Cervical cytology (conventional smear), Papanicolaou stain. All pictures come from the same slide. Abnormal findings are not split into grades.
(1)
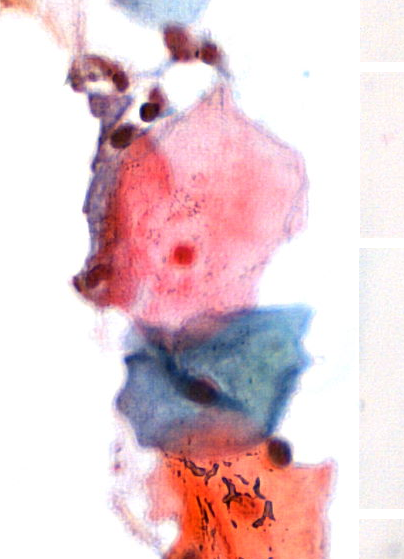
Interpretation: not suitable for evaluation.
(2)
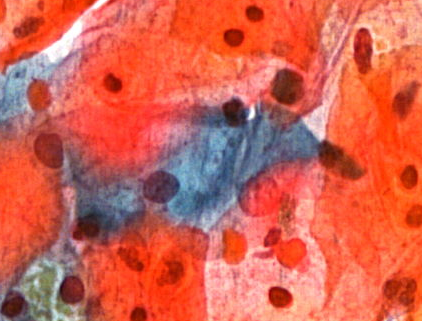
Classified as normal, NILM.
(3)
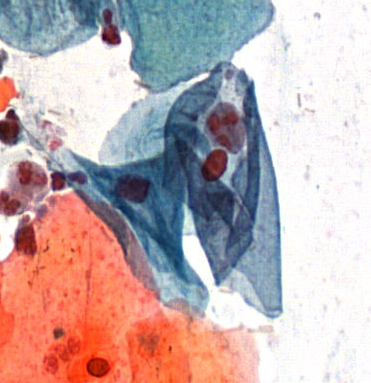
Seen here: normal, NILM.
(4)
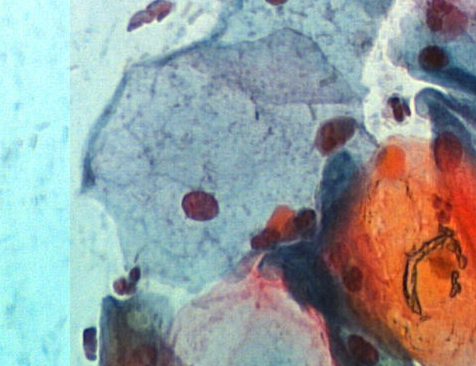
Read as normal, NILM.
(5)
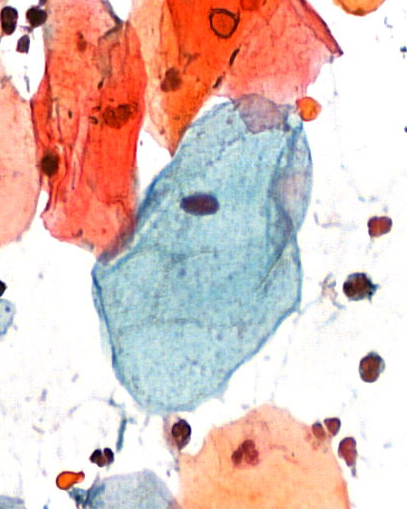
Read as normal, NILM.
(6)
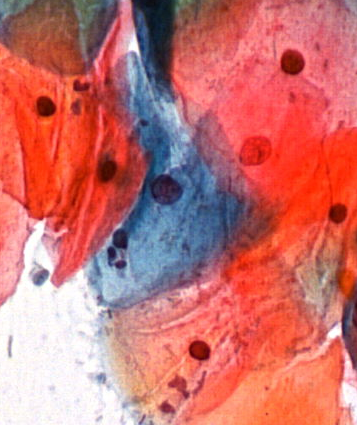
Read as normal, NILM.